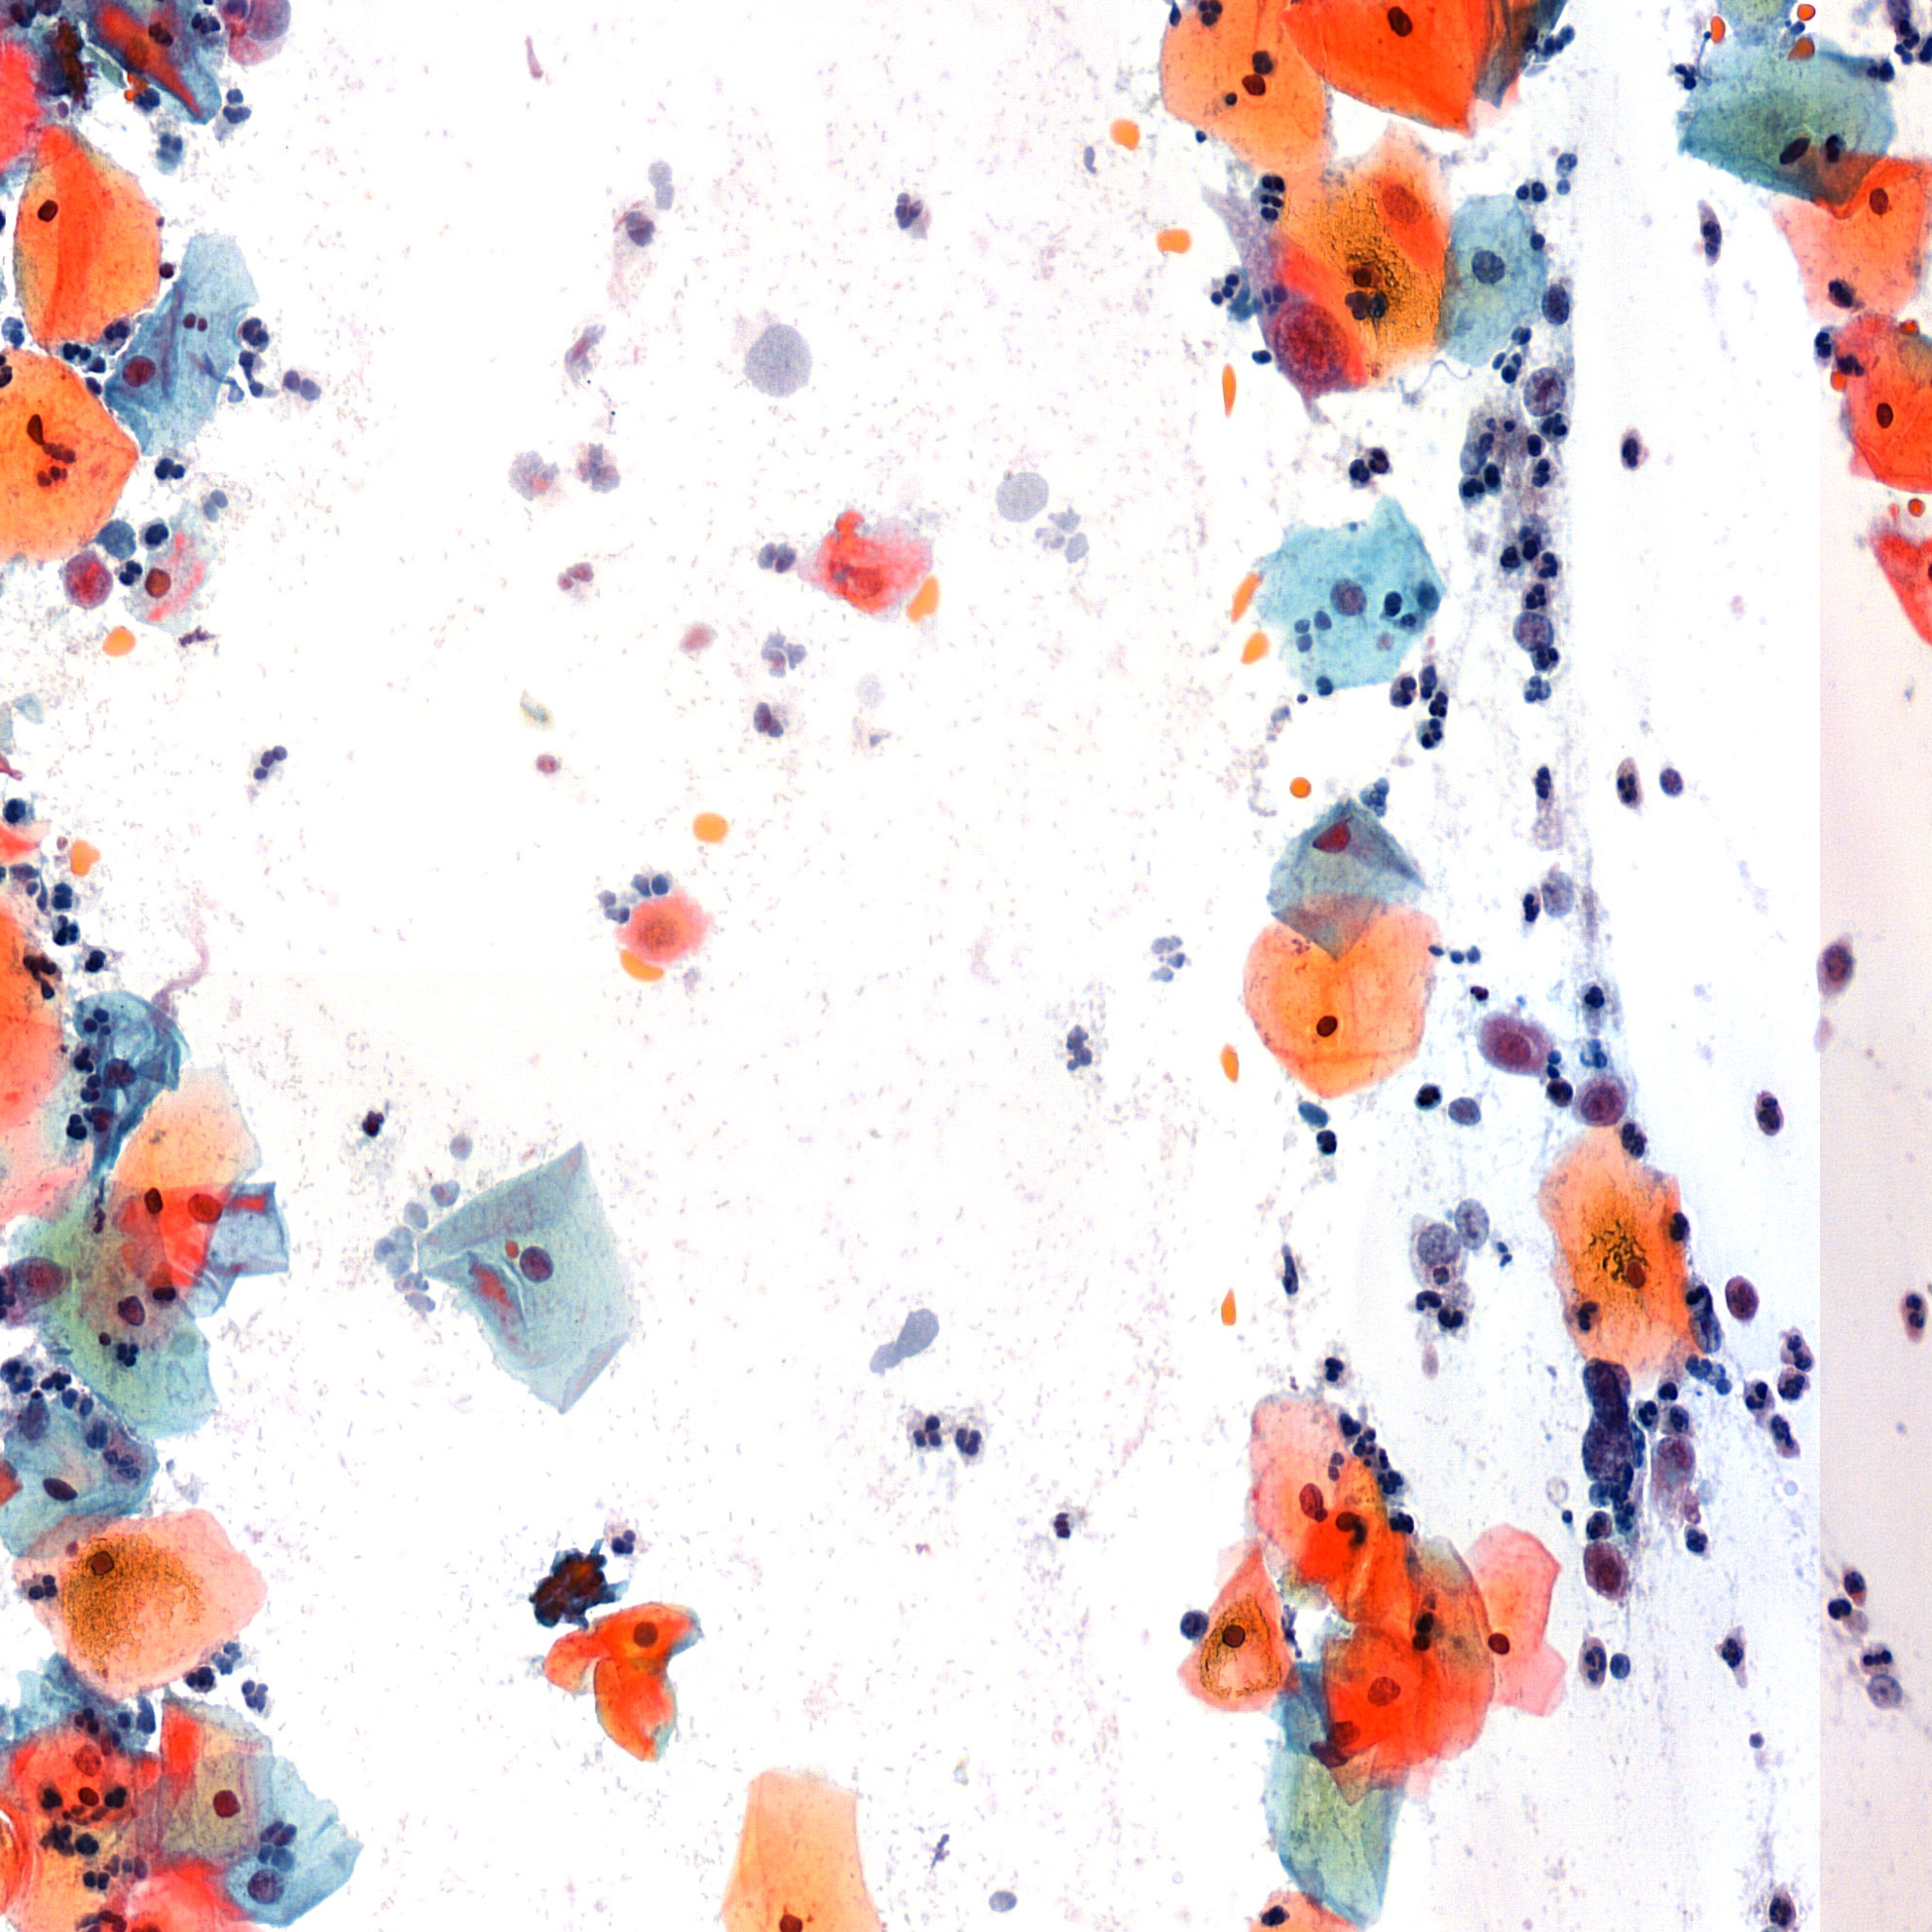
Conventional Pap smear, Papanicolaou stain, scanned with a 20x objective.
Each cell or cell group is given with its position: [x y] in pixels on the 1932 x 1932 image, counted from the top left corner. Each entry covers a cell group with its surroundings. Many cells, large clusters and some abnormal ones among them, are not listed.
Negative for intraepithelial lesion or malignancy (NILM): [1760 128]; [1499 275]; [181 340]; [1349 599]; [1348 877]; [527 1281]; [252 1801]